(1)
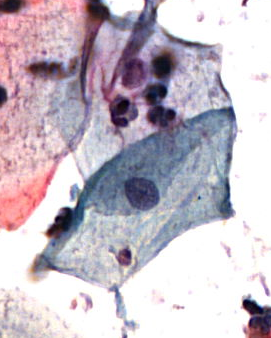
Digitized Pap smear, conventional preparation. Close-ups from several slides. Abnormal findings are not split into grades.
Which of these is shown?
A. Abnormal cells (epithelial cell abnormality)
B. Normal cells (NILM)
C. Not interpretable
B. Normal cells (NILM)
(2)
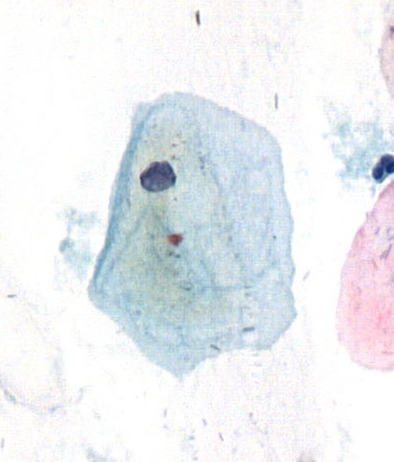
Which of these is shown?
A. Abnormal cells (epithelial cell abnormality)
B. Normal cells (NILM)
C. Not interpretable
B. Normal cells (NILM)
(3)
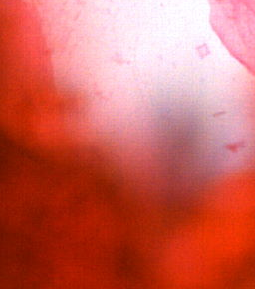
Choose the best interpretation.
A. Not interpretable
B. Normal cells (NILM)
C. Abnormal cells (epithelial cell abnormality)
A. Not interpretable